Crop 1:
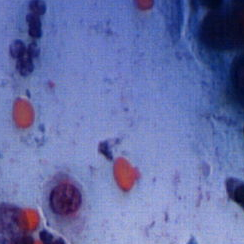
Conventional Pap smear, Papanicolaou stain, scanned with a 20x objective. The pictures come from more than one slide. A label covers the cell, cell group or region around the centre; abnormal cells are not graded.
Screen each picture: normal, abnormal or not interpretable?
Interpretation: not suitable for evaluation.
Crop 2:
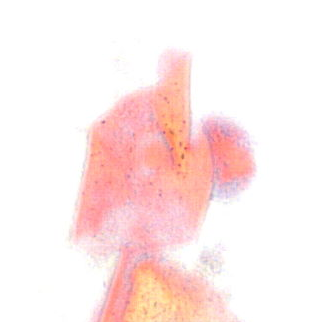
Interpretation: not suitable for evaluation.
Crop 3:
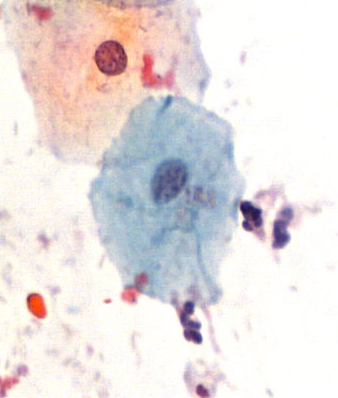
Seen here: negative for intraepithelial lesion or malignancy (NILM).
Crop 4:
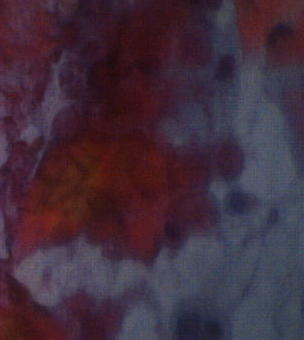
Classified as not suitable for evaluation.
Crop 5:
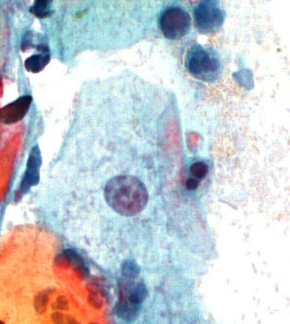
Seen here: abnormal cells (epithelial cell abnormality).
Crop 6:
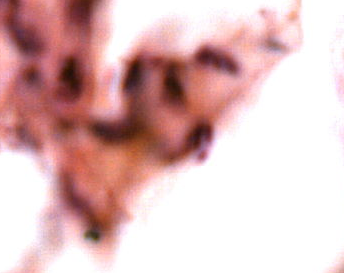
Interpretation: not suitable for evaluation.
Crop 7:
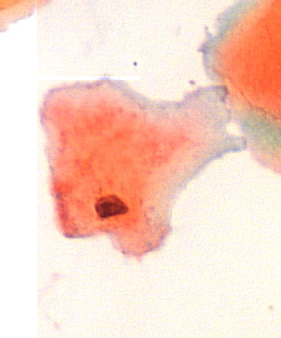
Negative for intraepithelial lesion or malignancy (NILM).
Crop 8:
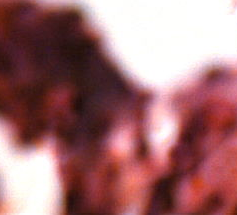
Read as not suitable for evaluation.